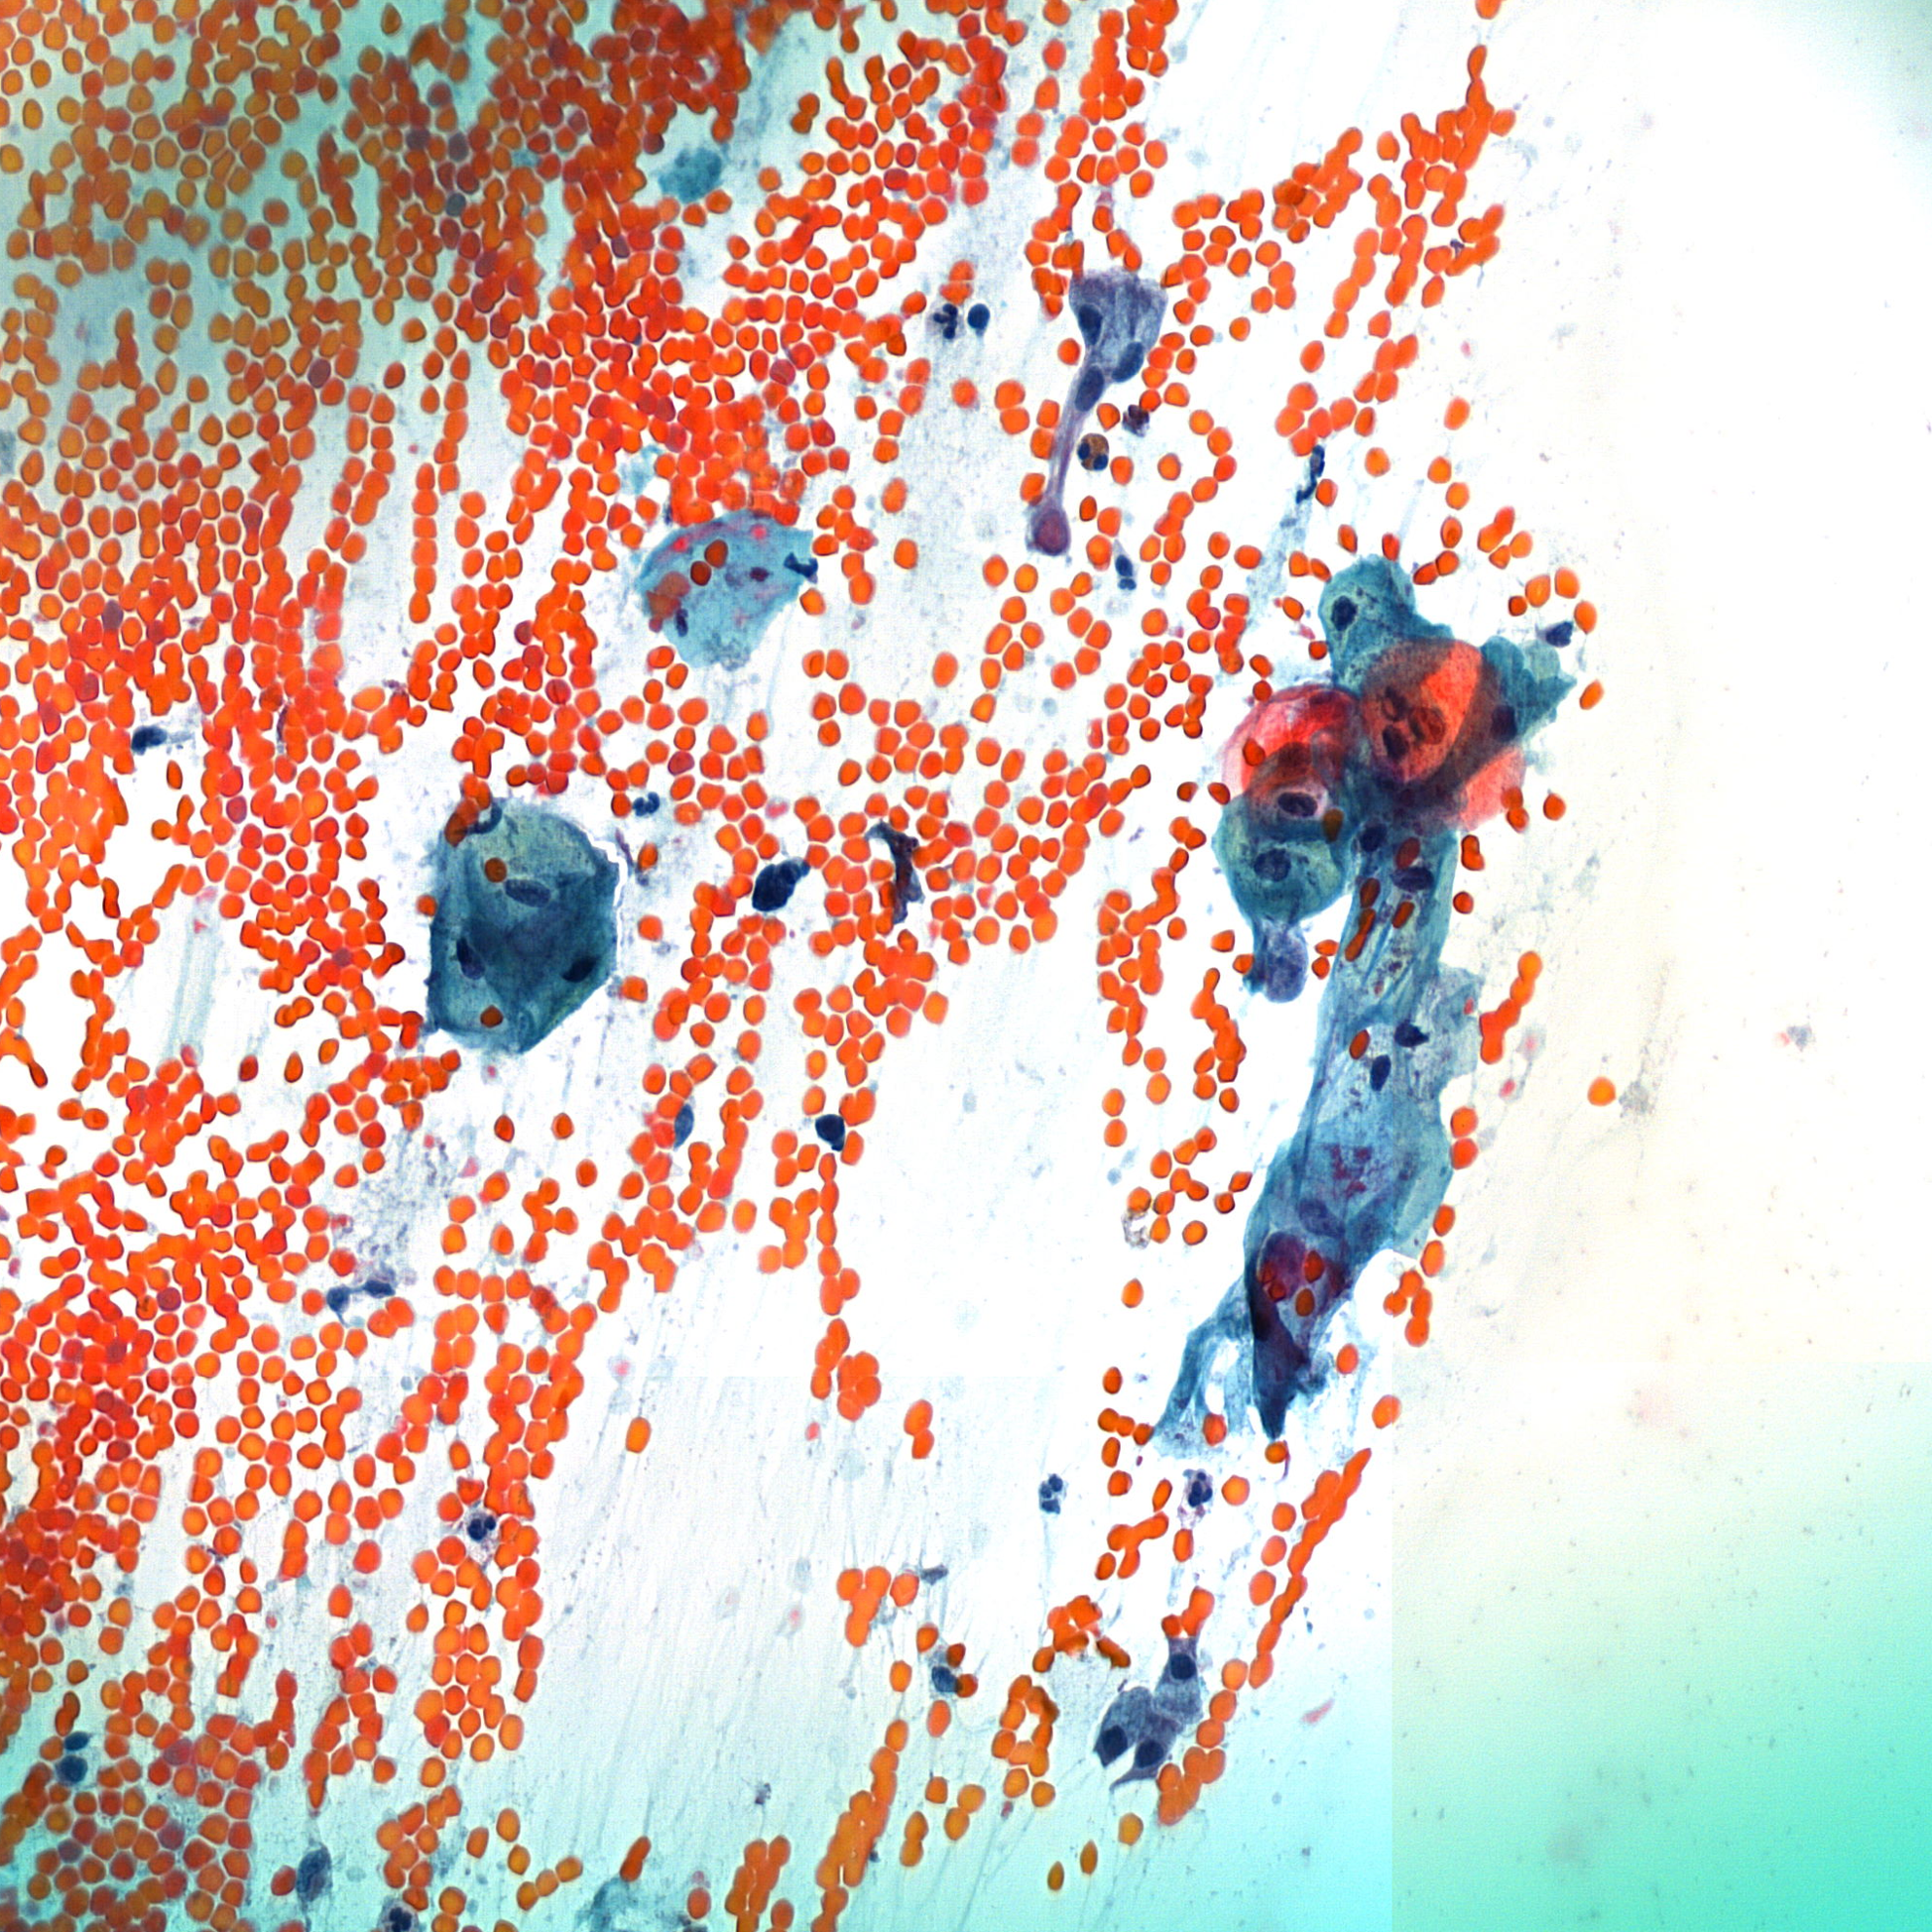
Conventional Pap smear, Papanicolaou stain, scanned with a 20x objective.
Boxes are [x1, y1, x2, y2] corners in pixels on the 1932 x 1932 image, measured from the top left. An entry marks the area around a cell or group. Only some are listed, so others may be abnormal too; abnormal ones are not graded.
- [0, 0, 185, 166]: not suitable for evaluation
- [1286, 34, 1585, 320]: not suitable for evaluation
- [1086, 1216, 1419, 1501]: abnormal epithelial cells